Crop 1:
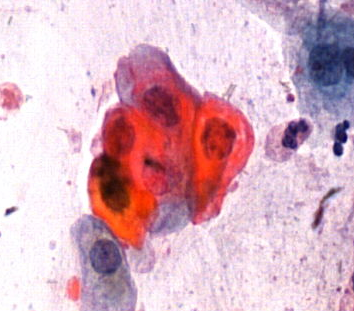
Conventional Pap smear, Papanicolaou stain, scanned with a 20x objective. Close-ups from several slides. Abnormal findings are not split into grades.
Screening result: abnormal epithelial cells
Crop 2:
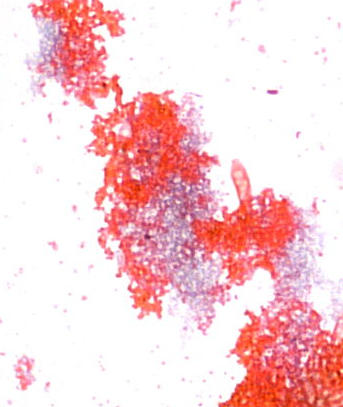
Screening result: not suitable for evaluation
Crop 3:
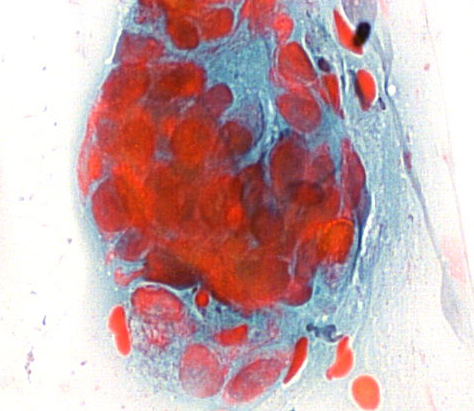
Screening result: negative for intraepithelial lesion or malignancy (NILM)